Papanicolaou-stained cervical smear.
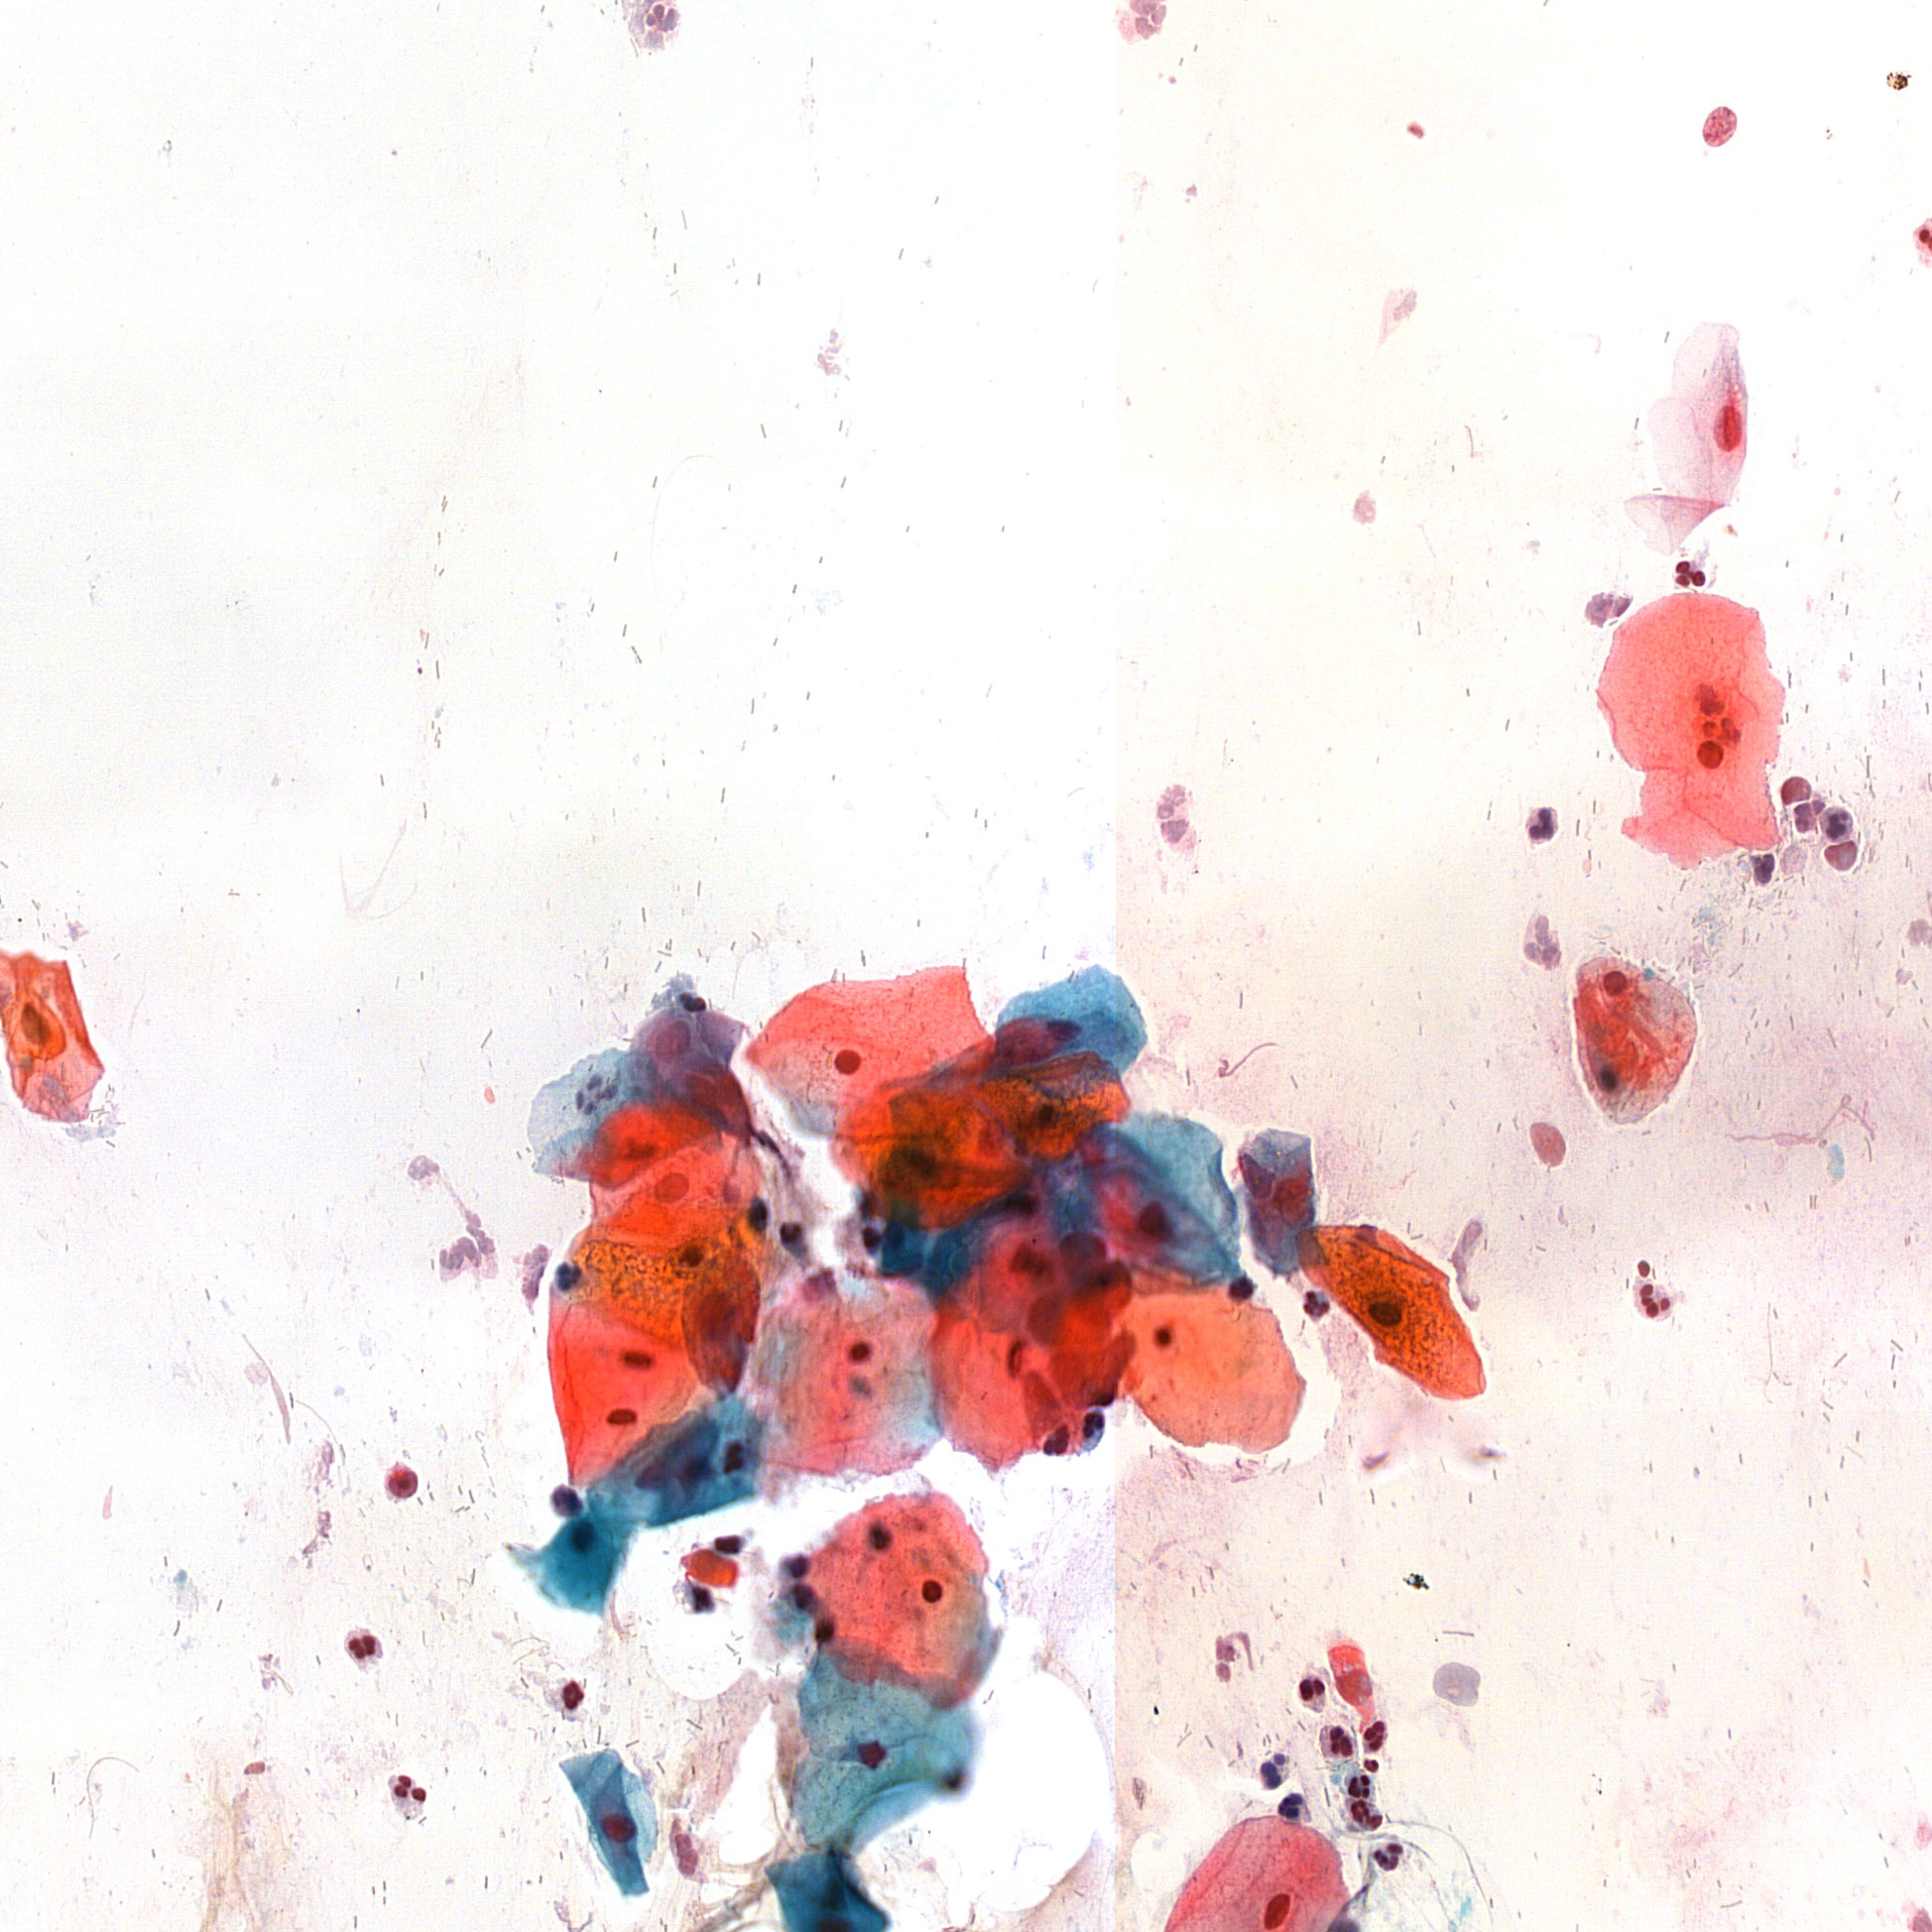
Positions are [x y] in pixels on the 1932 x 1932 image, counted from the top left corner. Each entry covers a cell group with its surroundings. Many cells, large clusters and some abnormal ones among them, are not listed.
- [1710 419]: normal, NILM
- [1695 713]: normal, NILM
- [48 1038]: normal, NILM
- [889 1674]: normal, NILM
- [627 1828]: normal, NILM